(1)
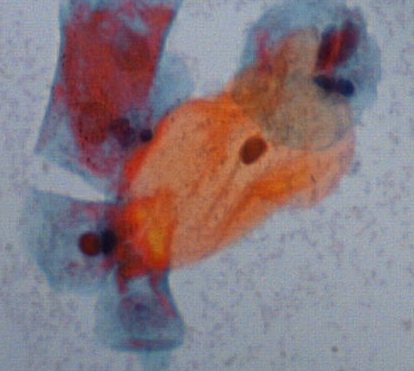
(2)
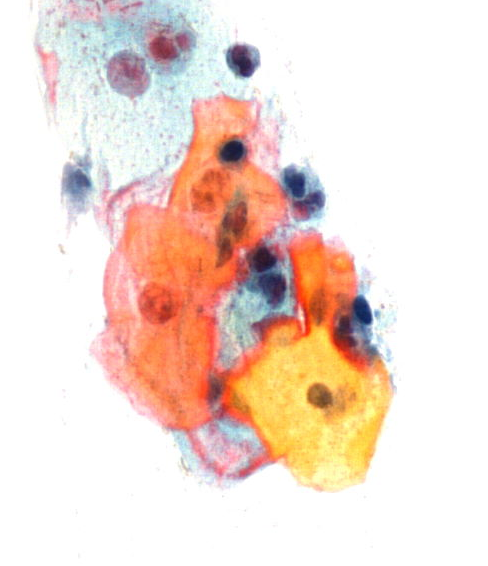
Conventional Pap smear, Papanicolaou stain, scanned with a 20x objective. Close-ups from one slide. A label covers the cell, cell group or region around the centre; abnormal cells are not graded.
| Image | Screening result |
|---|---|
| 1 | negative for intraepithelial lesion or malignancy (NILM) |
| 2 | negative for intraepithelial lesion or malignancy (NILM) |